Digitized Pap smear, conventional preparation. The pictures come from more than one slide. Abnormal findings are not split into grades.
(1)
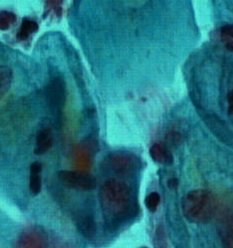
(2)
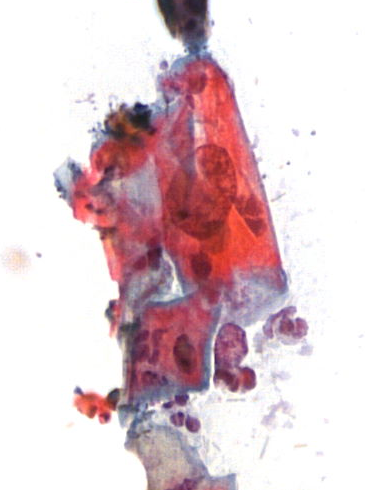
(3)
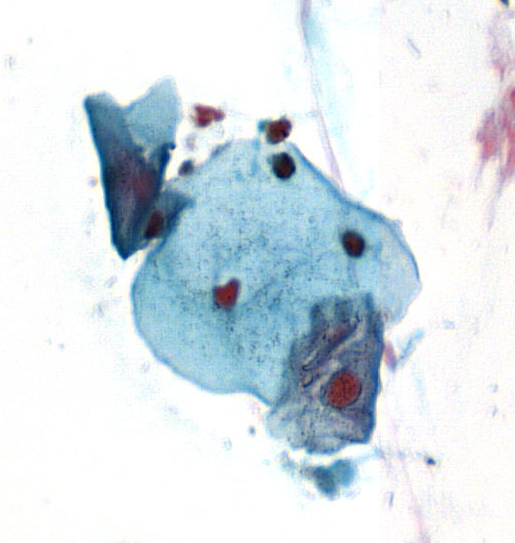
Image 1: normal, NILM
Image 2: abnormal epithelial cells
Image 3: normal, NILM